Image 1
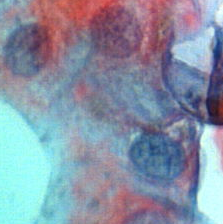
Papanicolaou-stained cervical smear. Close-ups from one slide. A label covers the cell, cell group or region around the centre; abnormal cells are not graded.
Screening result: abnormal epithelial cells
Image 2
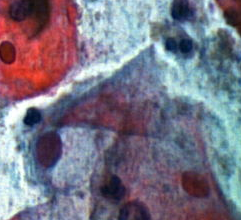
Screening result: normal cells (NILM)
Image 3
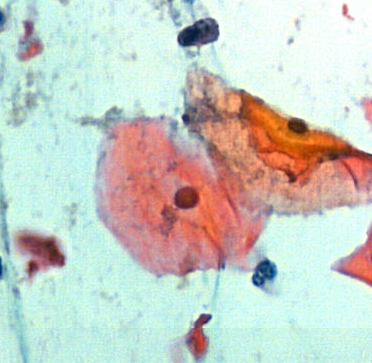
Screening result: normal cells (NILM)
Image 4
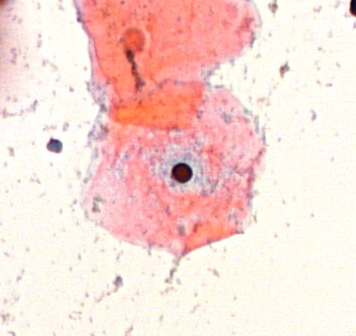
Screening result: normal cells (NILM)
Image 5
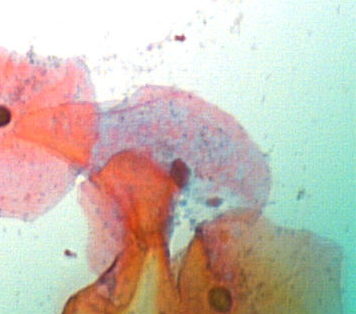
Screening result: normal cells (NILM)
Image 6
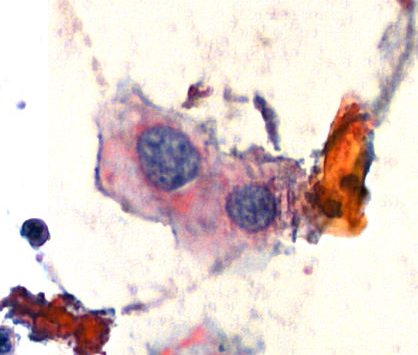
Screening result: abnormal epithelial cells
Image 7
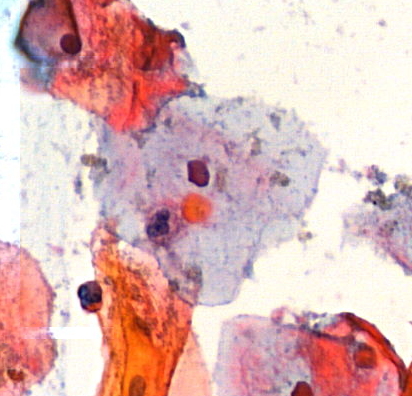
Screening result: normal cells (NILM)